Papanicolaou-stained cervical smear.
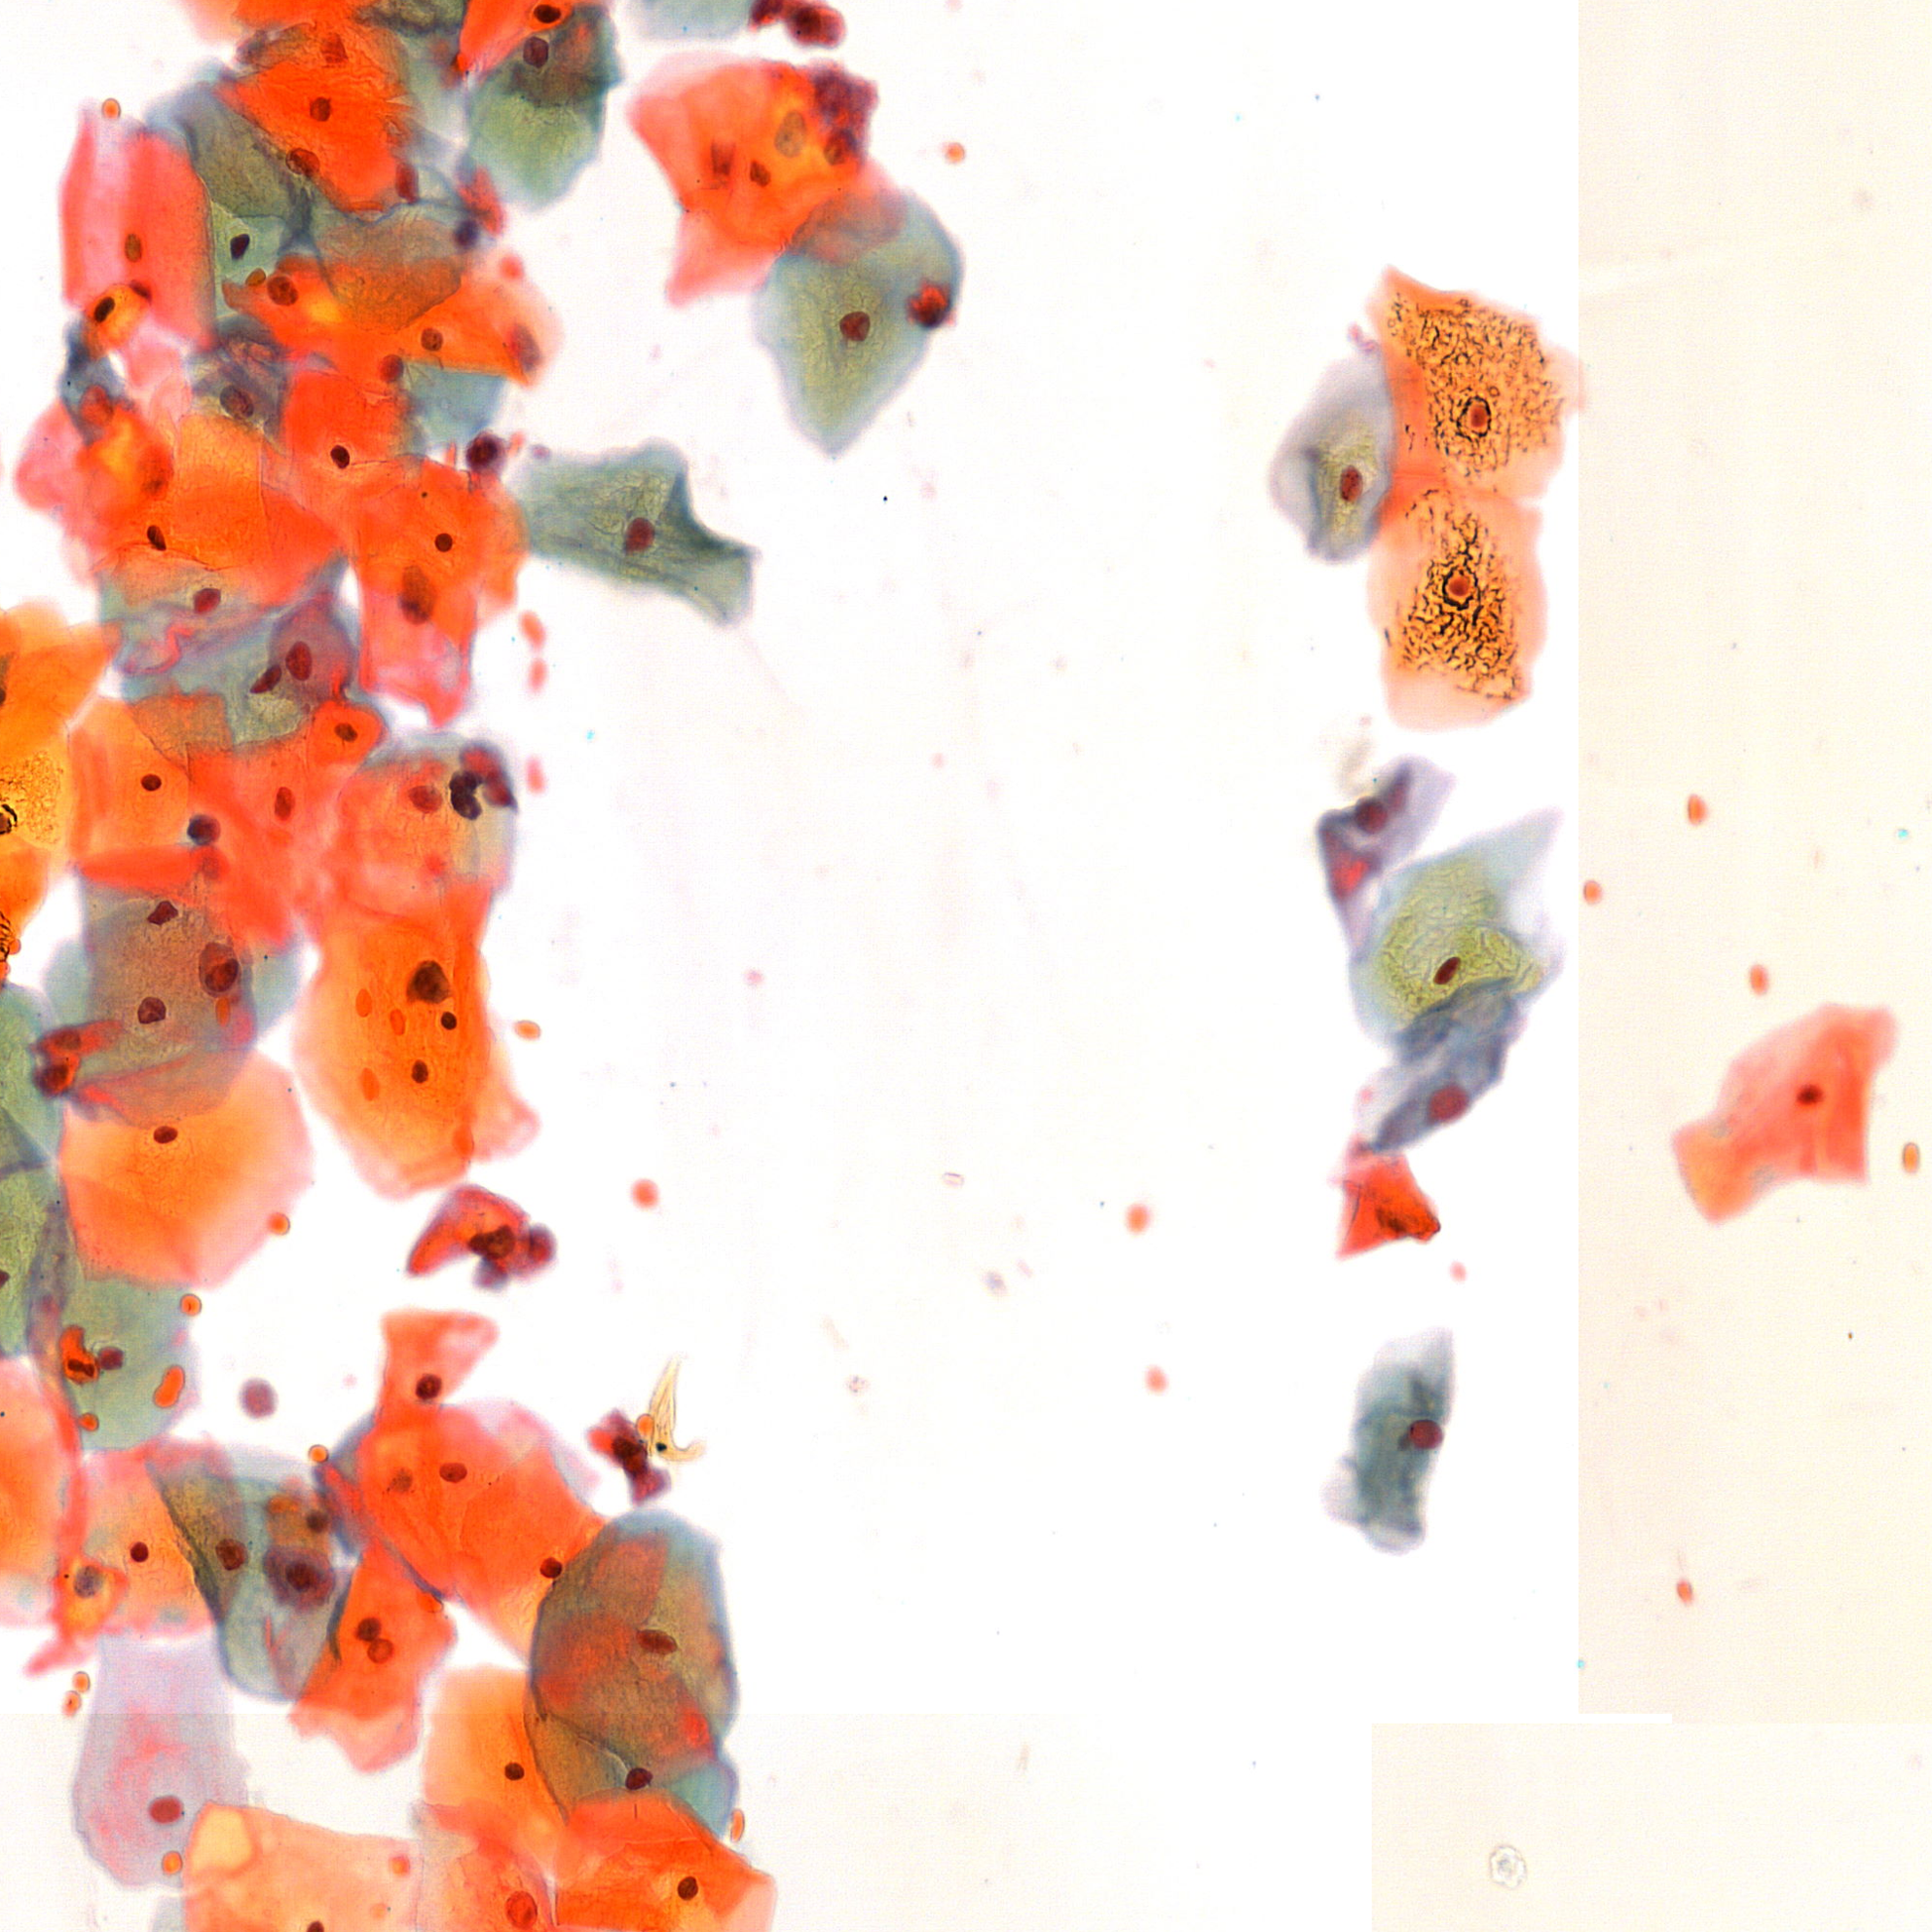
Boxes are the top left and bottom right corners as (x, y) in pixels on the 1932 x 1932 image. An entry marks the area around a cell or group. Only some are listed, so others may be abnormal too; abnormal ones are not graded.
Negative for intraepithelial lesion or malignancy (NILM): (118, 0), (519, 296); (0, 49), (310, 410); (0, 1327), (261, 1711)